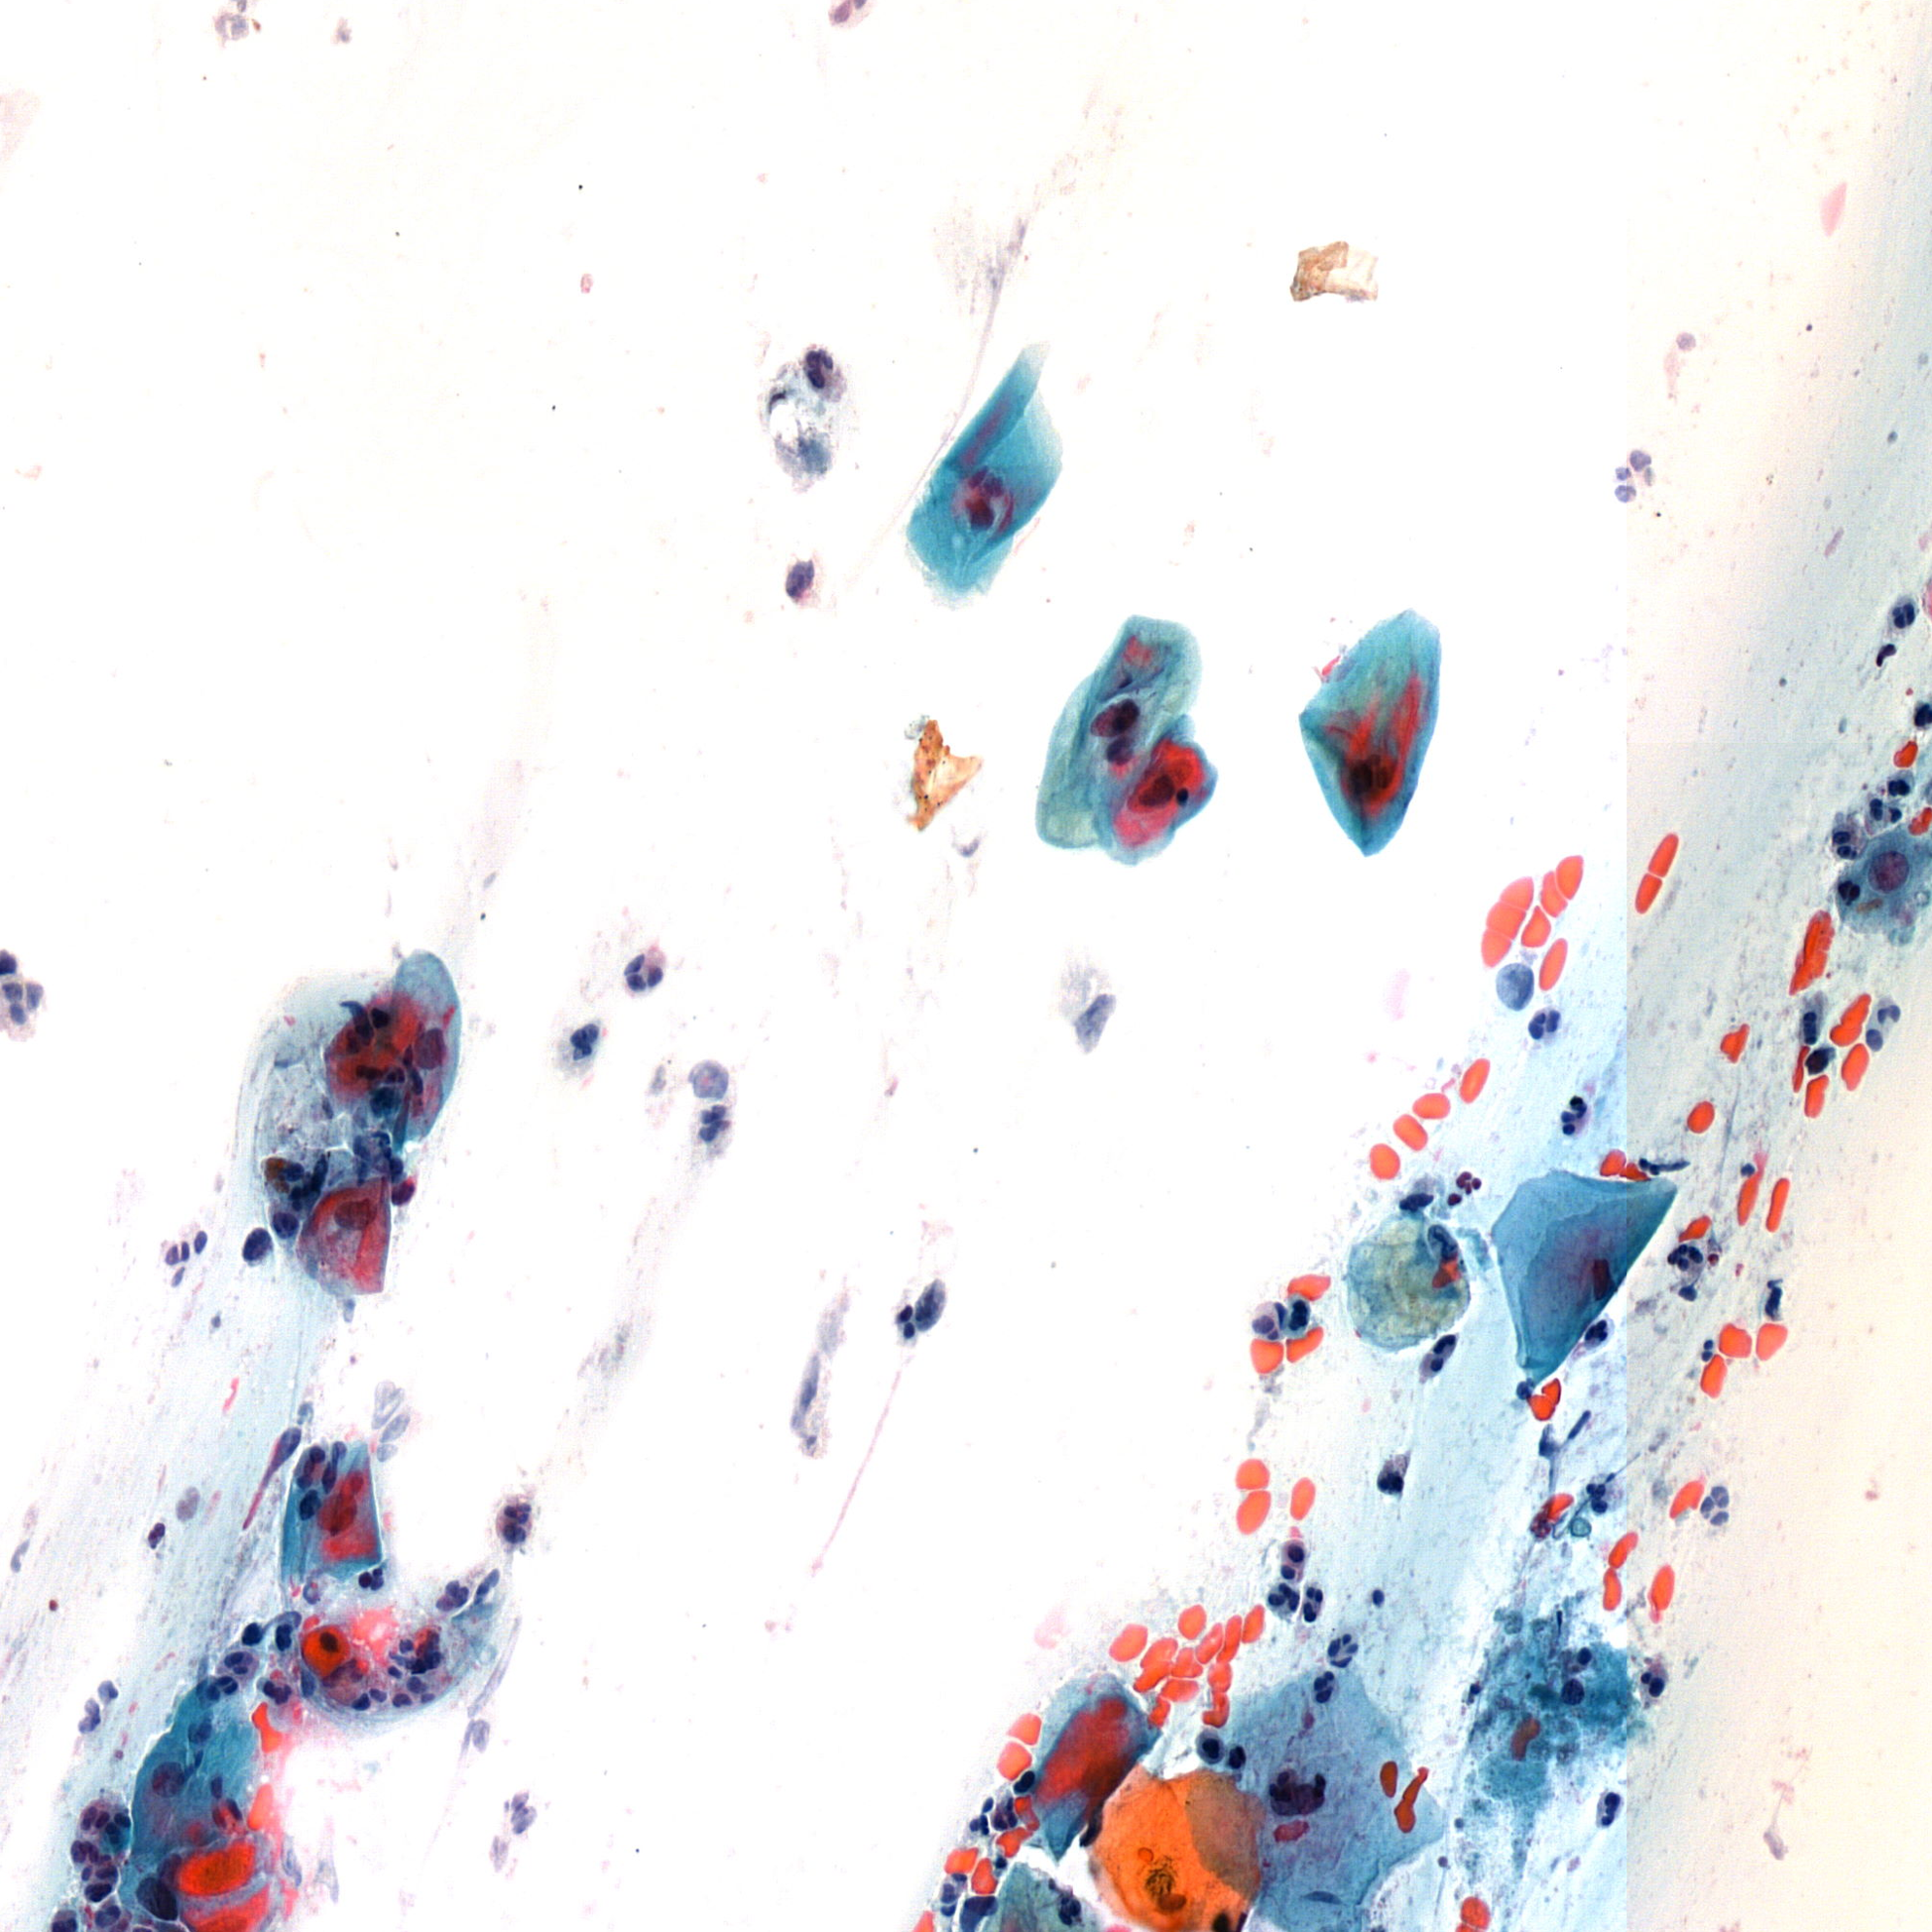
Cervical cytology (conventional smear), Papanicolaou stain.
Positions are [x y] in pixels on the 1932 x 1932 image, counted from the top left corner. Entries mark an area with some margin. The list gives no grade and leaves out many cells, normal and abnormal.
Epithelial cell abnormality: [1123 745]
Normal, NILM: [981 484]; [1889 877]; [337 1212]